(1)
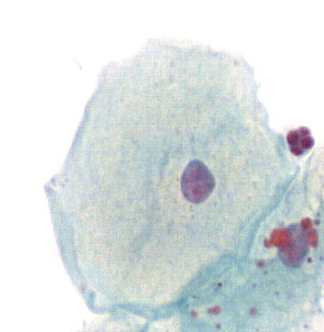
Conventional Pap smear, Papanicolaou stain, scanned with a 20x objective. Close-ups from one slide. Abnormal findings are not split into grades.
Read as normal cells (NILM).
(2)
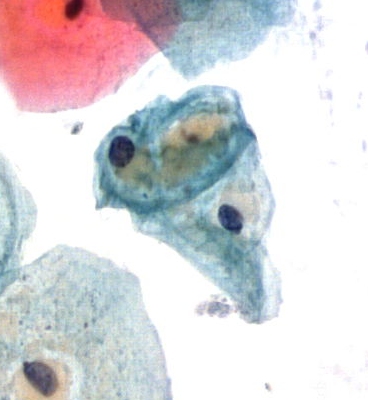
Interpretation: normal cells (NILM).